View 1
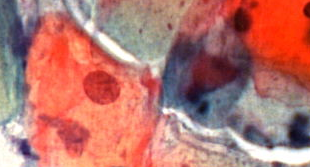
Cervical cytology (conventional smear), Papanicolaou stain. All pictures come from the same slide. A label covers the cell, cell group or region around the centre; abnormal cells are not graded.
Interpretation: normal cells (NILM).
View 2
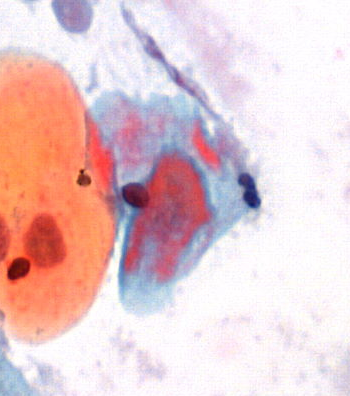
Interpretation: not suitable for evaluation.
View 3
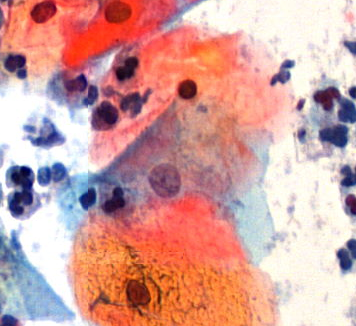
Read as normal cells (NILM).